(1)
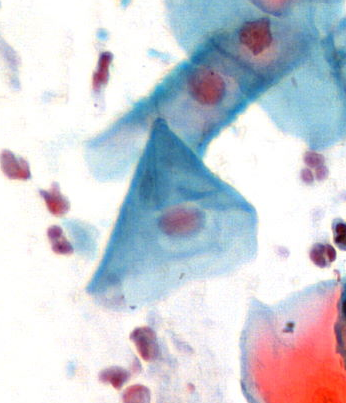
Cervical cytology (conventional smear), Papanicolaou stain.
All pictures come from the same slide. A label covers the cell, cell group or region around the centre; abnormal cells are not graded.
Read as normal cells (NILM).
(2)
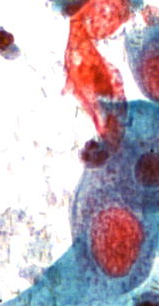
Read as epithelial cell abnormality.